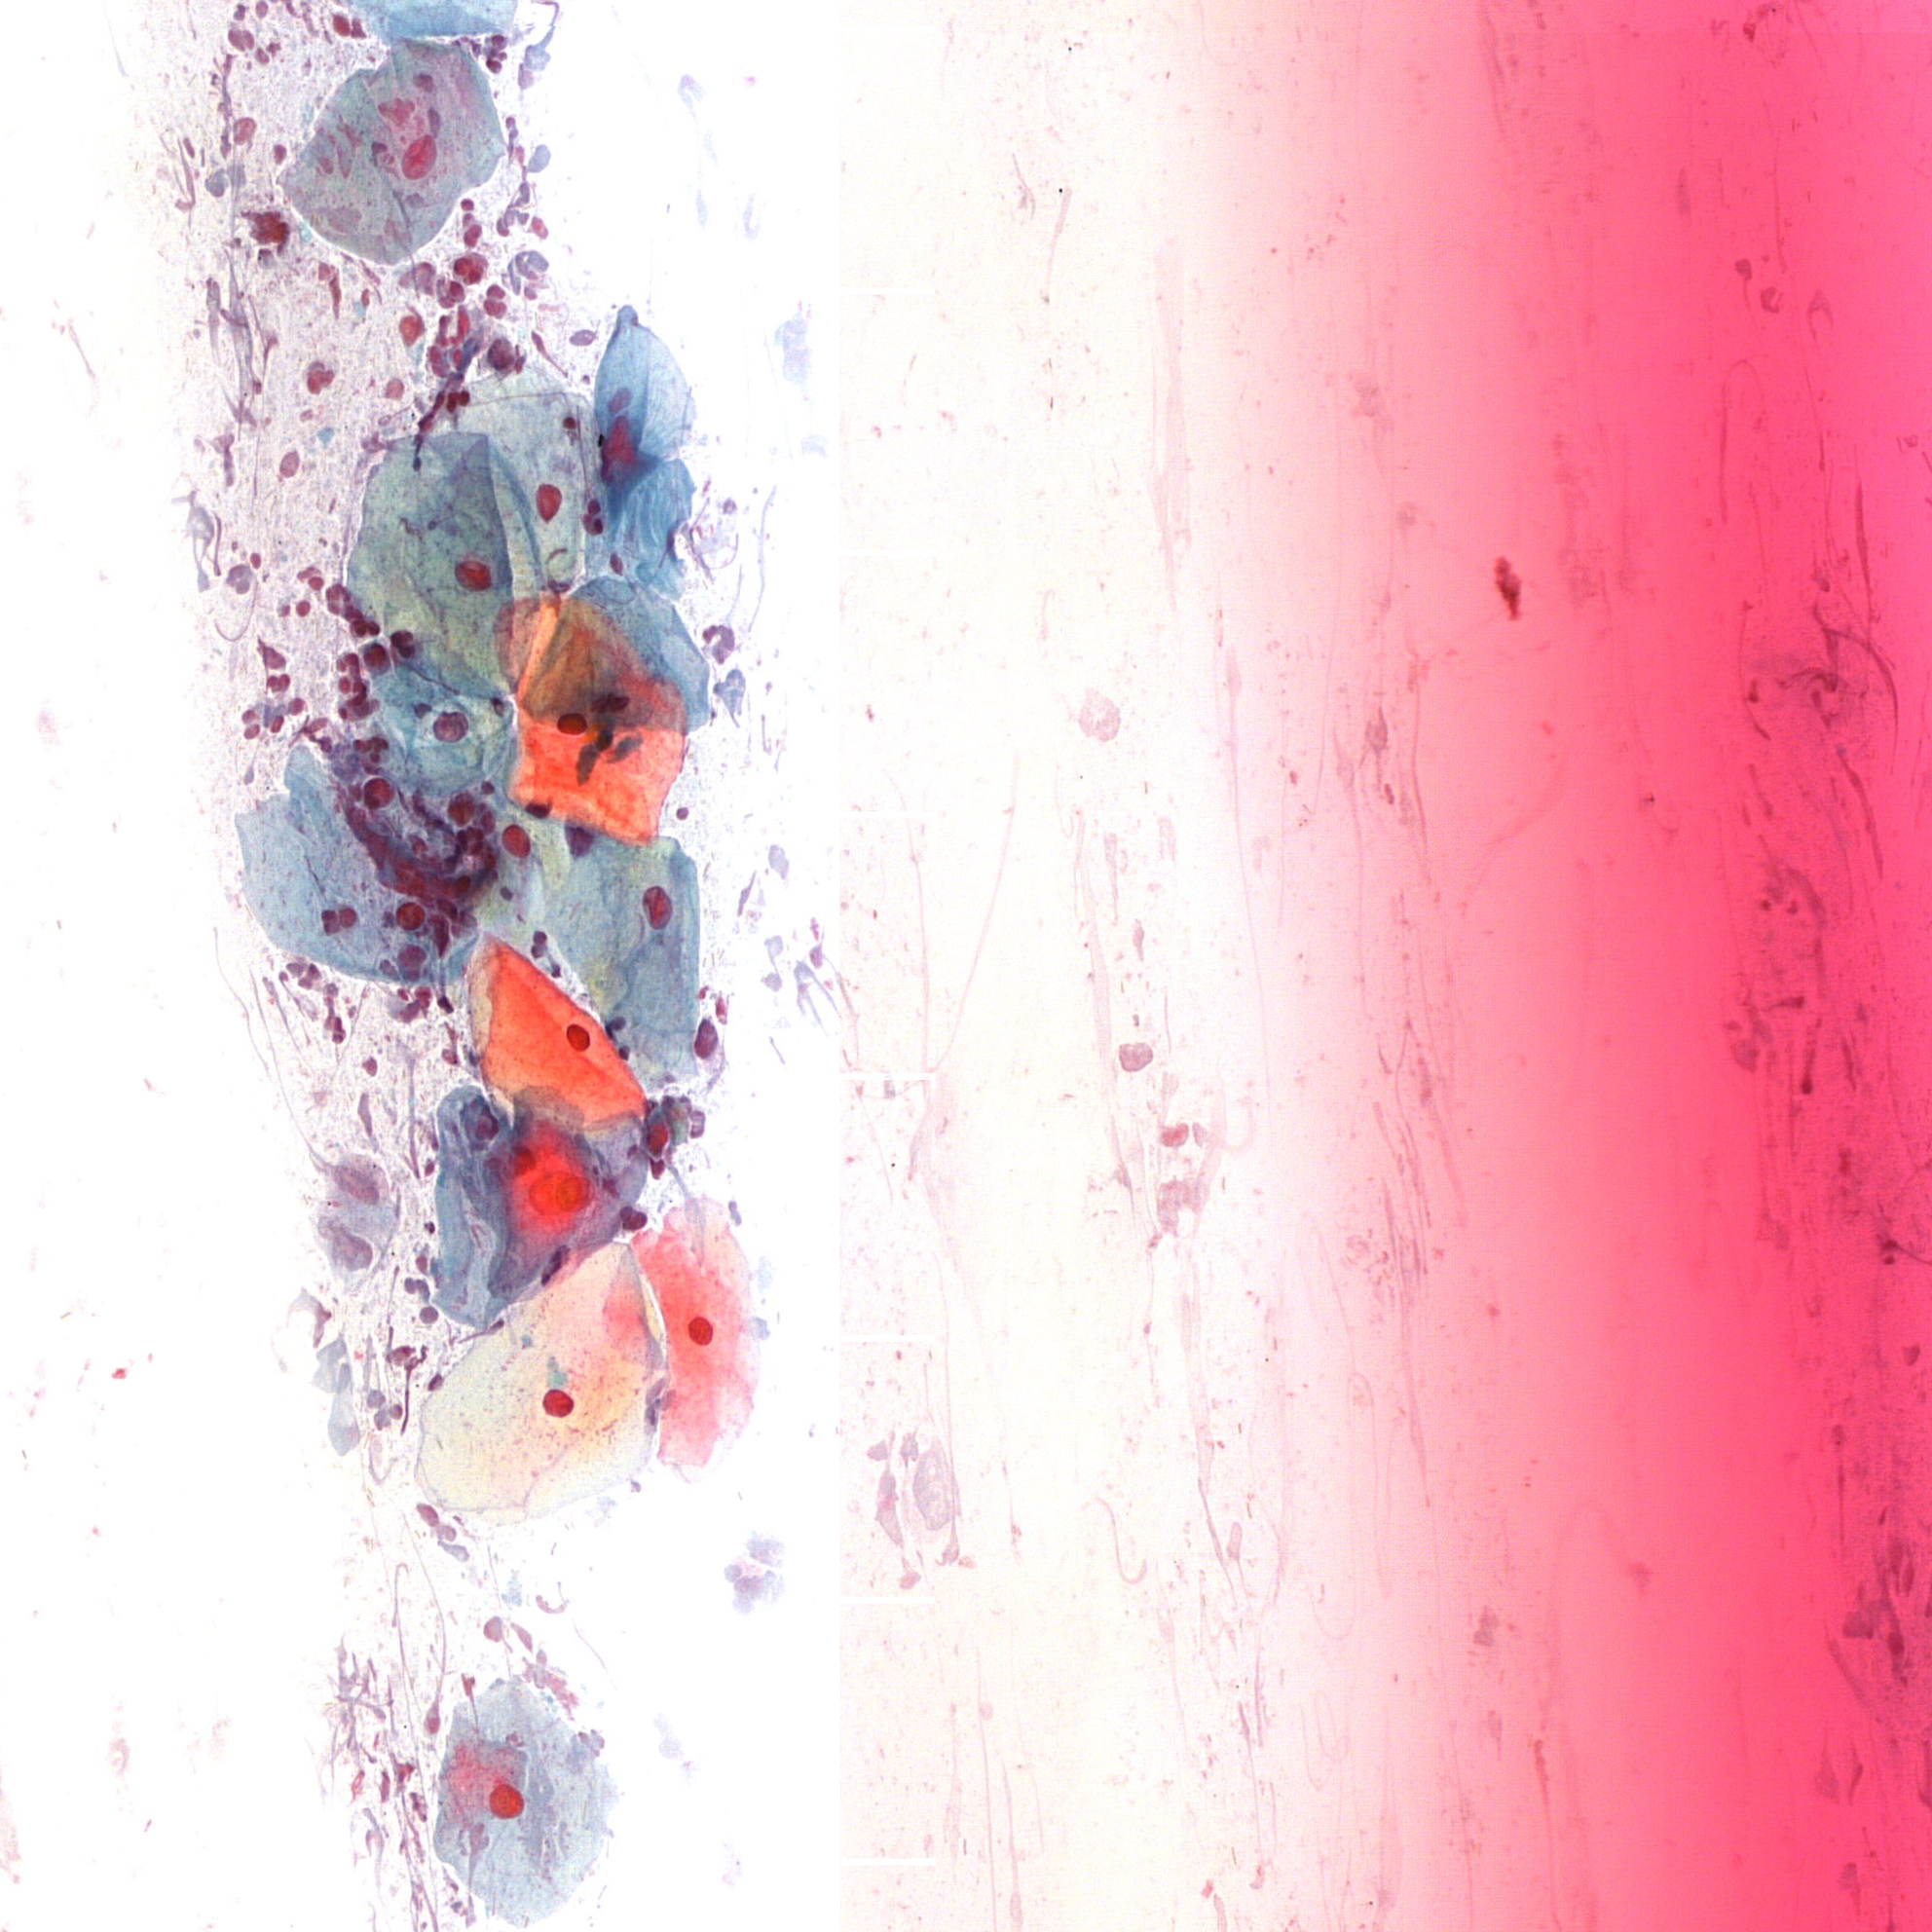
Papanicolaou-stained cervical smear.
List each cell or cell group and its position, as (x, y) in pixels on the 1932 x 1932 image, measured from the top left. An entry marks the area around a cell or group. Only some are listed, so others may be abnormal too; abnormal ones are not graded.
No epithelial abnormality (NILM): (366, 862); (525, 1765)